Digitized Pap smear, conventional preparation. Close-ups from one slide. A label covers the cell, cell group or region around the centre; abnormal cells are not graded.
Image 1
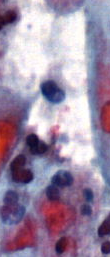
Read as not interpretable.
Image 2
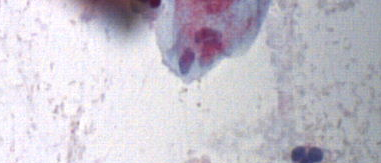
Seen here: not interpretable.